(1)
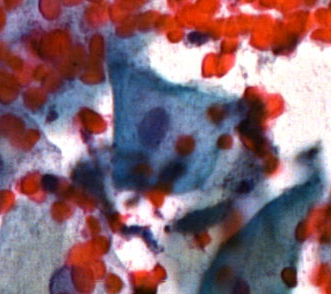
Digitized Pap smear, conventional preparation.
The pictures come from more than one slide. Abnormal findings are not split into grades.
{"screening_result": "normal cells (NILM)"}
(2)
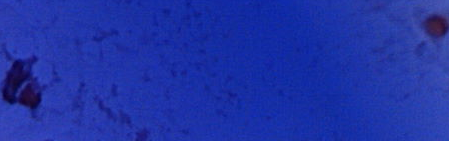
{"screening_result": "not interpretable"}
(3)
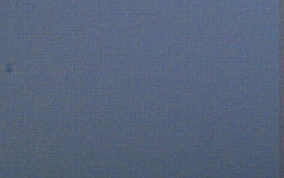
{"screening_result": "not interpretable"}
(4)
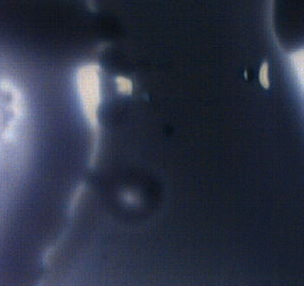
{"screening_result": "not interpretable"}
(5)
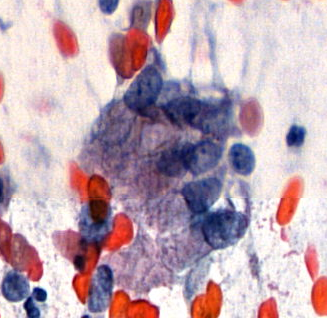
{"screening_result": "normal cells (NILM)"}
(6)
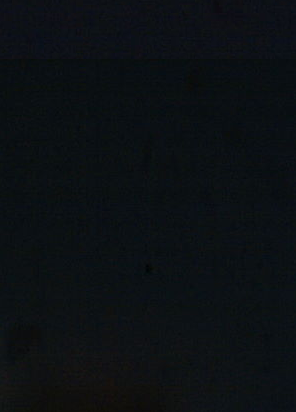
{"screening_result": "not interpretable"}